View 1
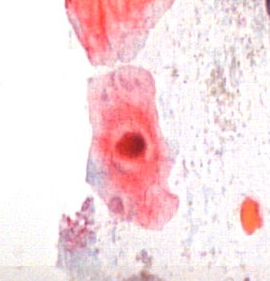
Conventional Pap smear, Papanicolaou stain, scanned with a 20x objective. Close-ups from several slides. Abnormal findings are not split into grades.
Screening result: negative for intraepithelial lesion or malignancy (NILM)
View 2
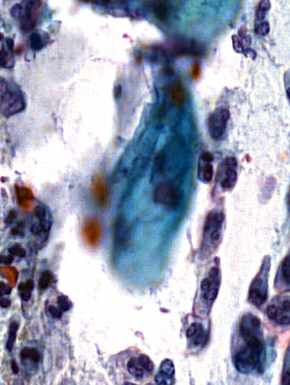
Screening result: not suitable for evaluation
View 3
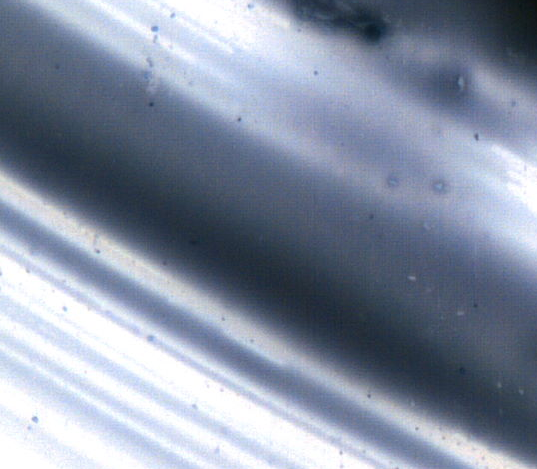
Screening result: not suitable for evaluation
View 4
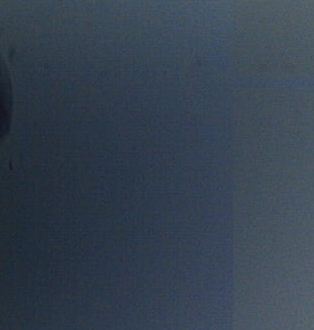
Screening result: not suitable for evaluation
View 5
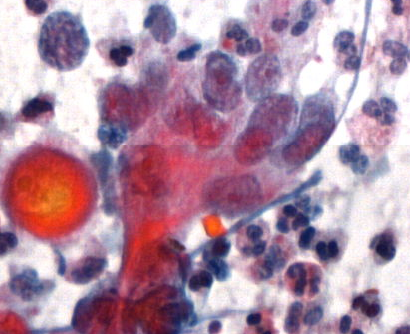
Screening result: epithelial cell abnormality